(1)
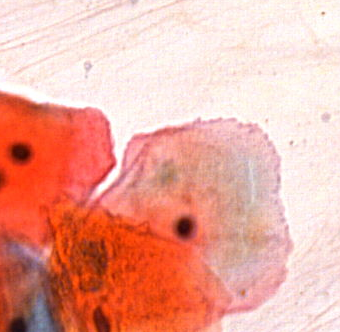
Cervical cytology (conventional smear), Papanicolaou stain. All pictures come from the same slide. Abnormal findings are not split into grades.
Read as no epithelial abnormality (NILM).
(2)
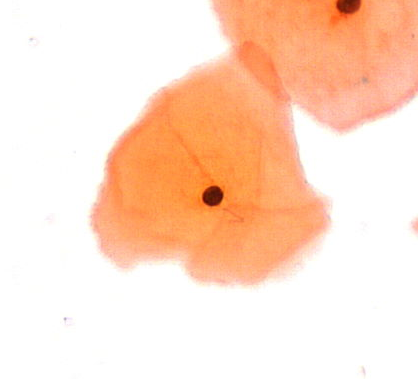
Seen here: no epithelial abnormality (NILM).